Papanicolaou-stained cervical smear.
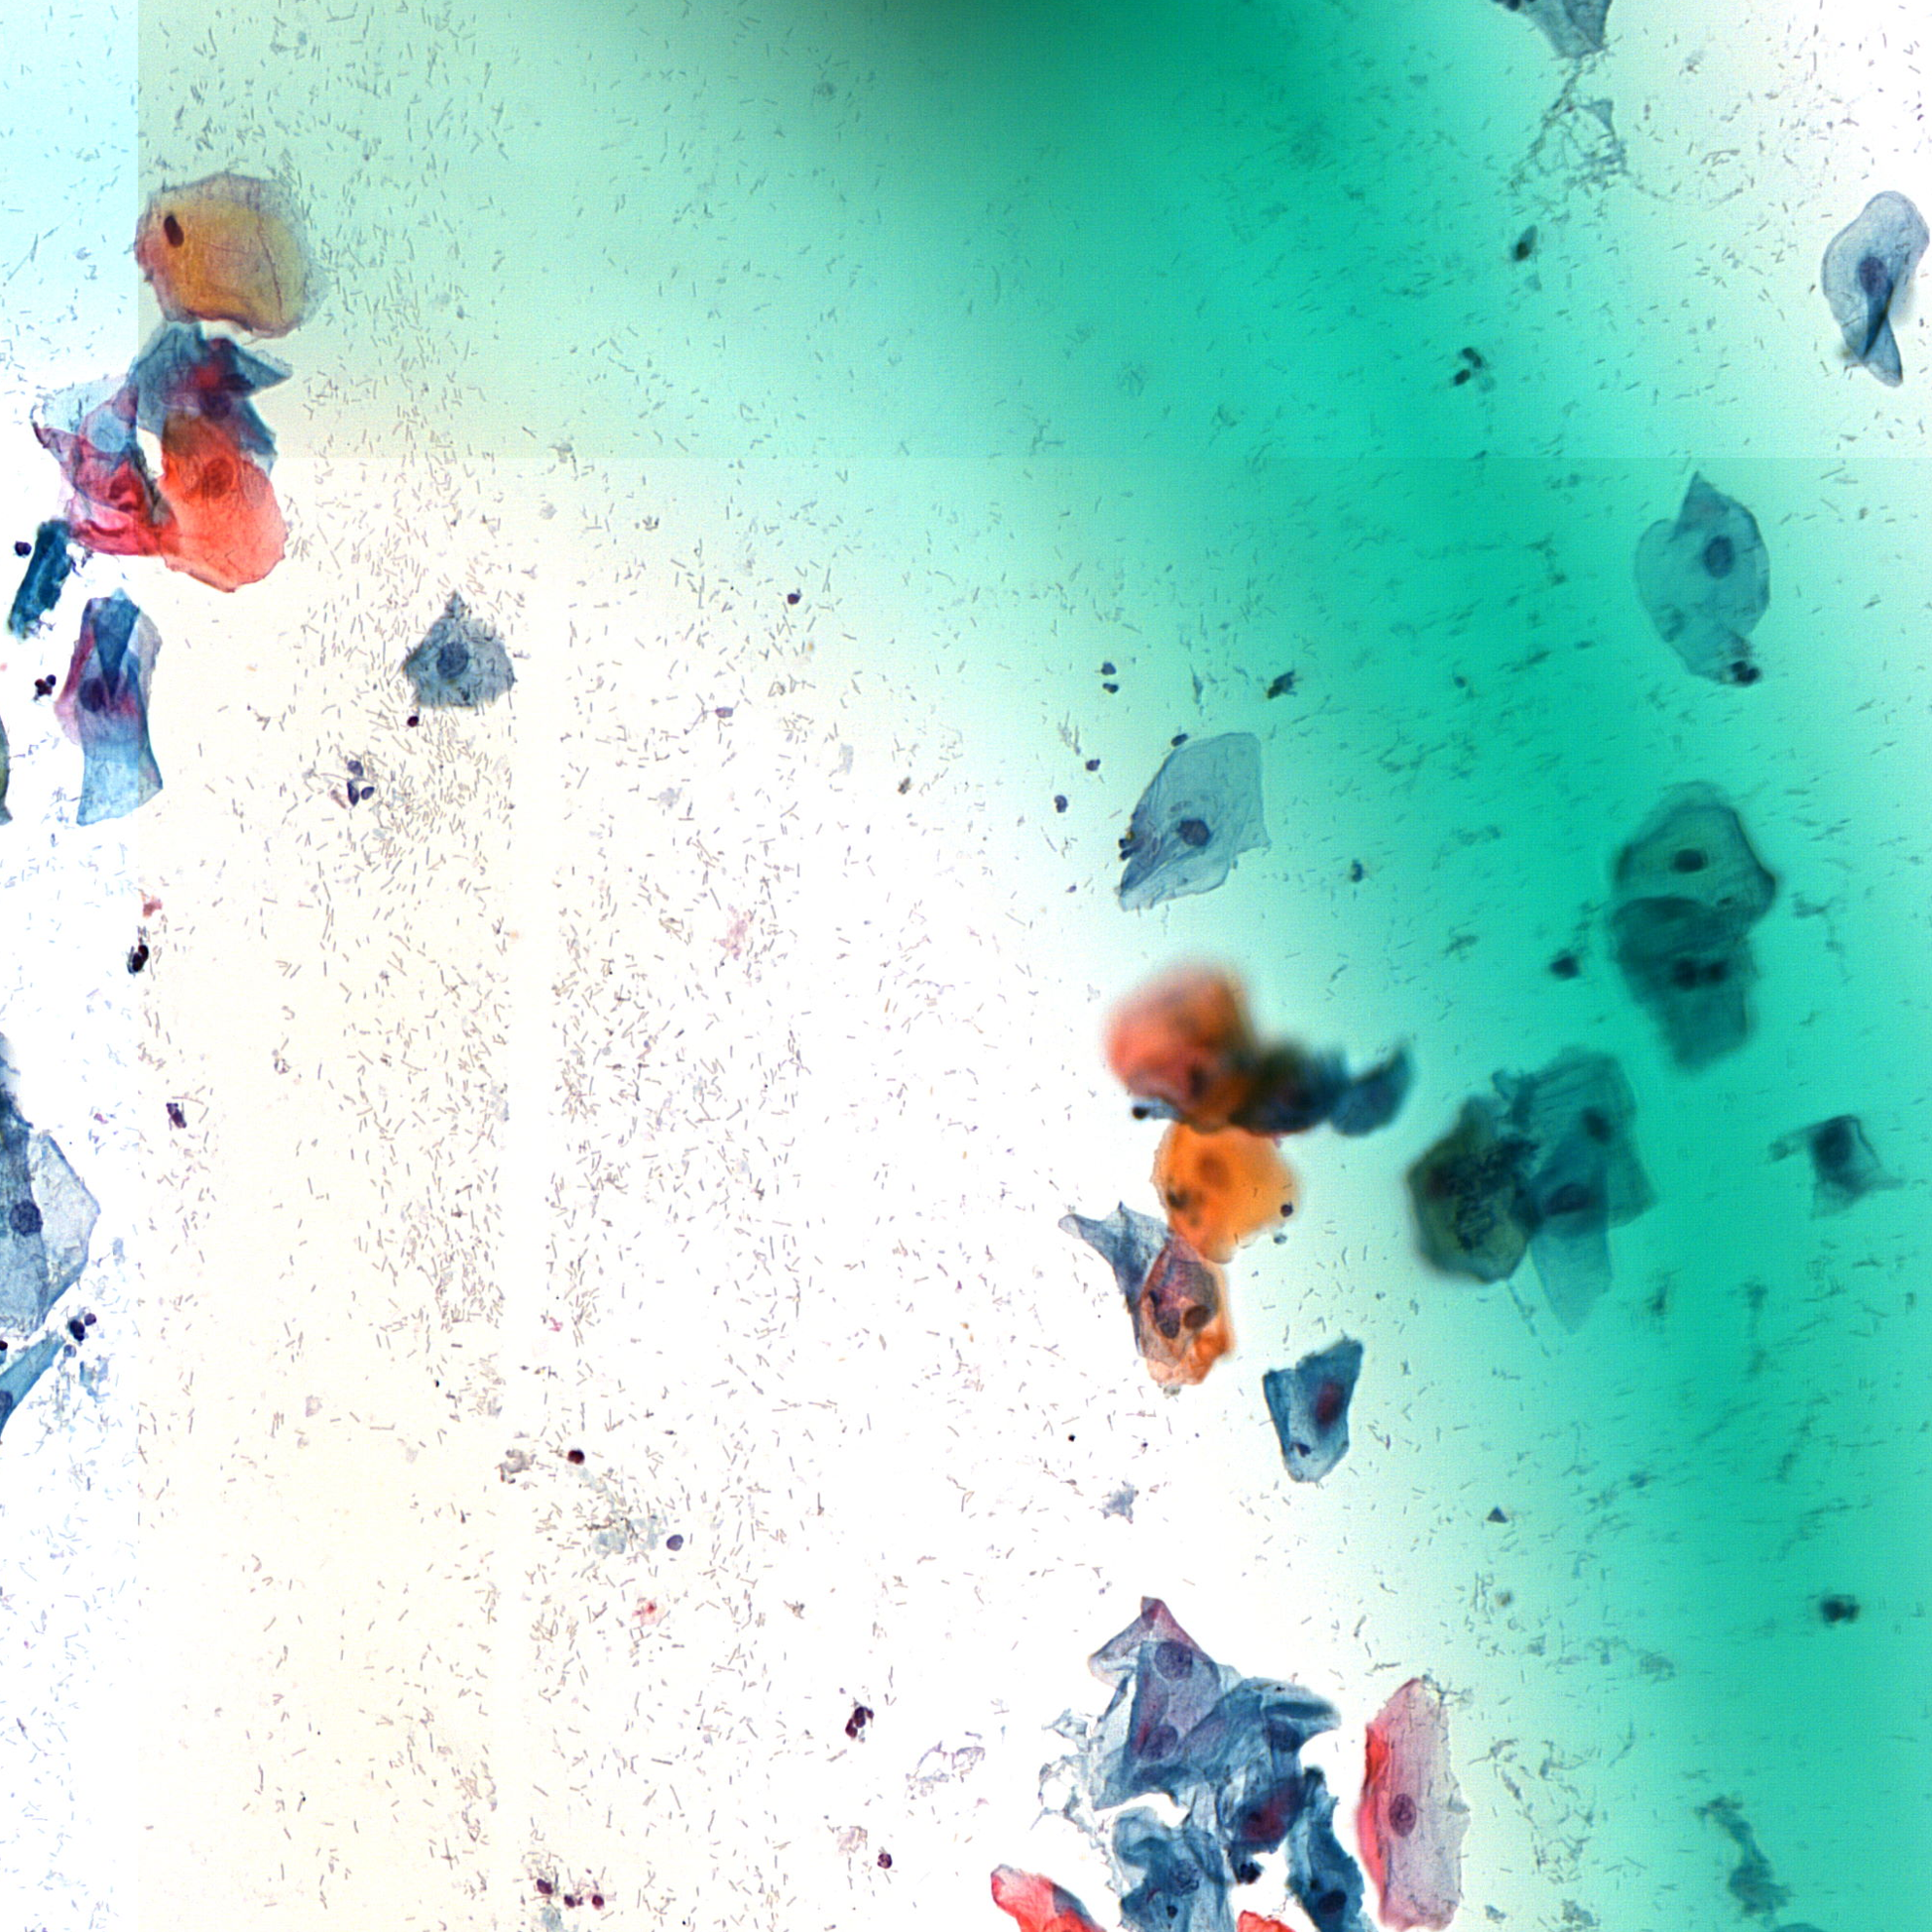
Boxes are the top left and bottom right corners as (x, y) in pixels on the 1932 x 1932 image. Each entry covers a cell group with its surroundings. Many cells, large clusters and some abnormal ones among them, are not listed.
Abnormal cells (epithelial cell abnormality): (1014, 1526), (1420, 1902)
No epithelial abnormality (NILM): (1177, 1256), (1459, 1568)
Not suitable for evaluation: (0, 974), (154, 1416)